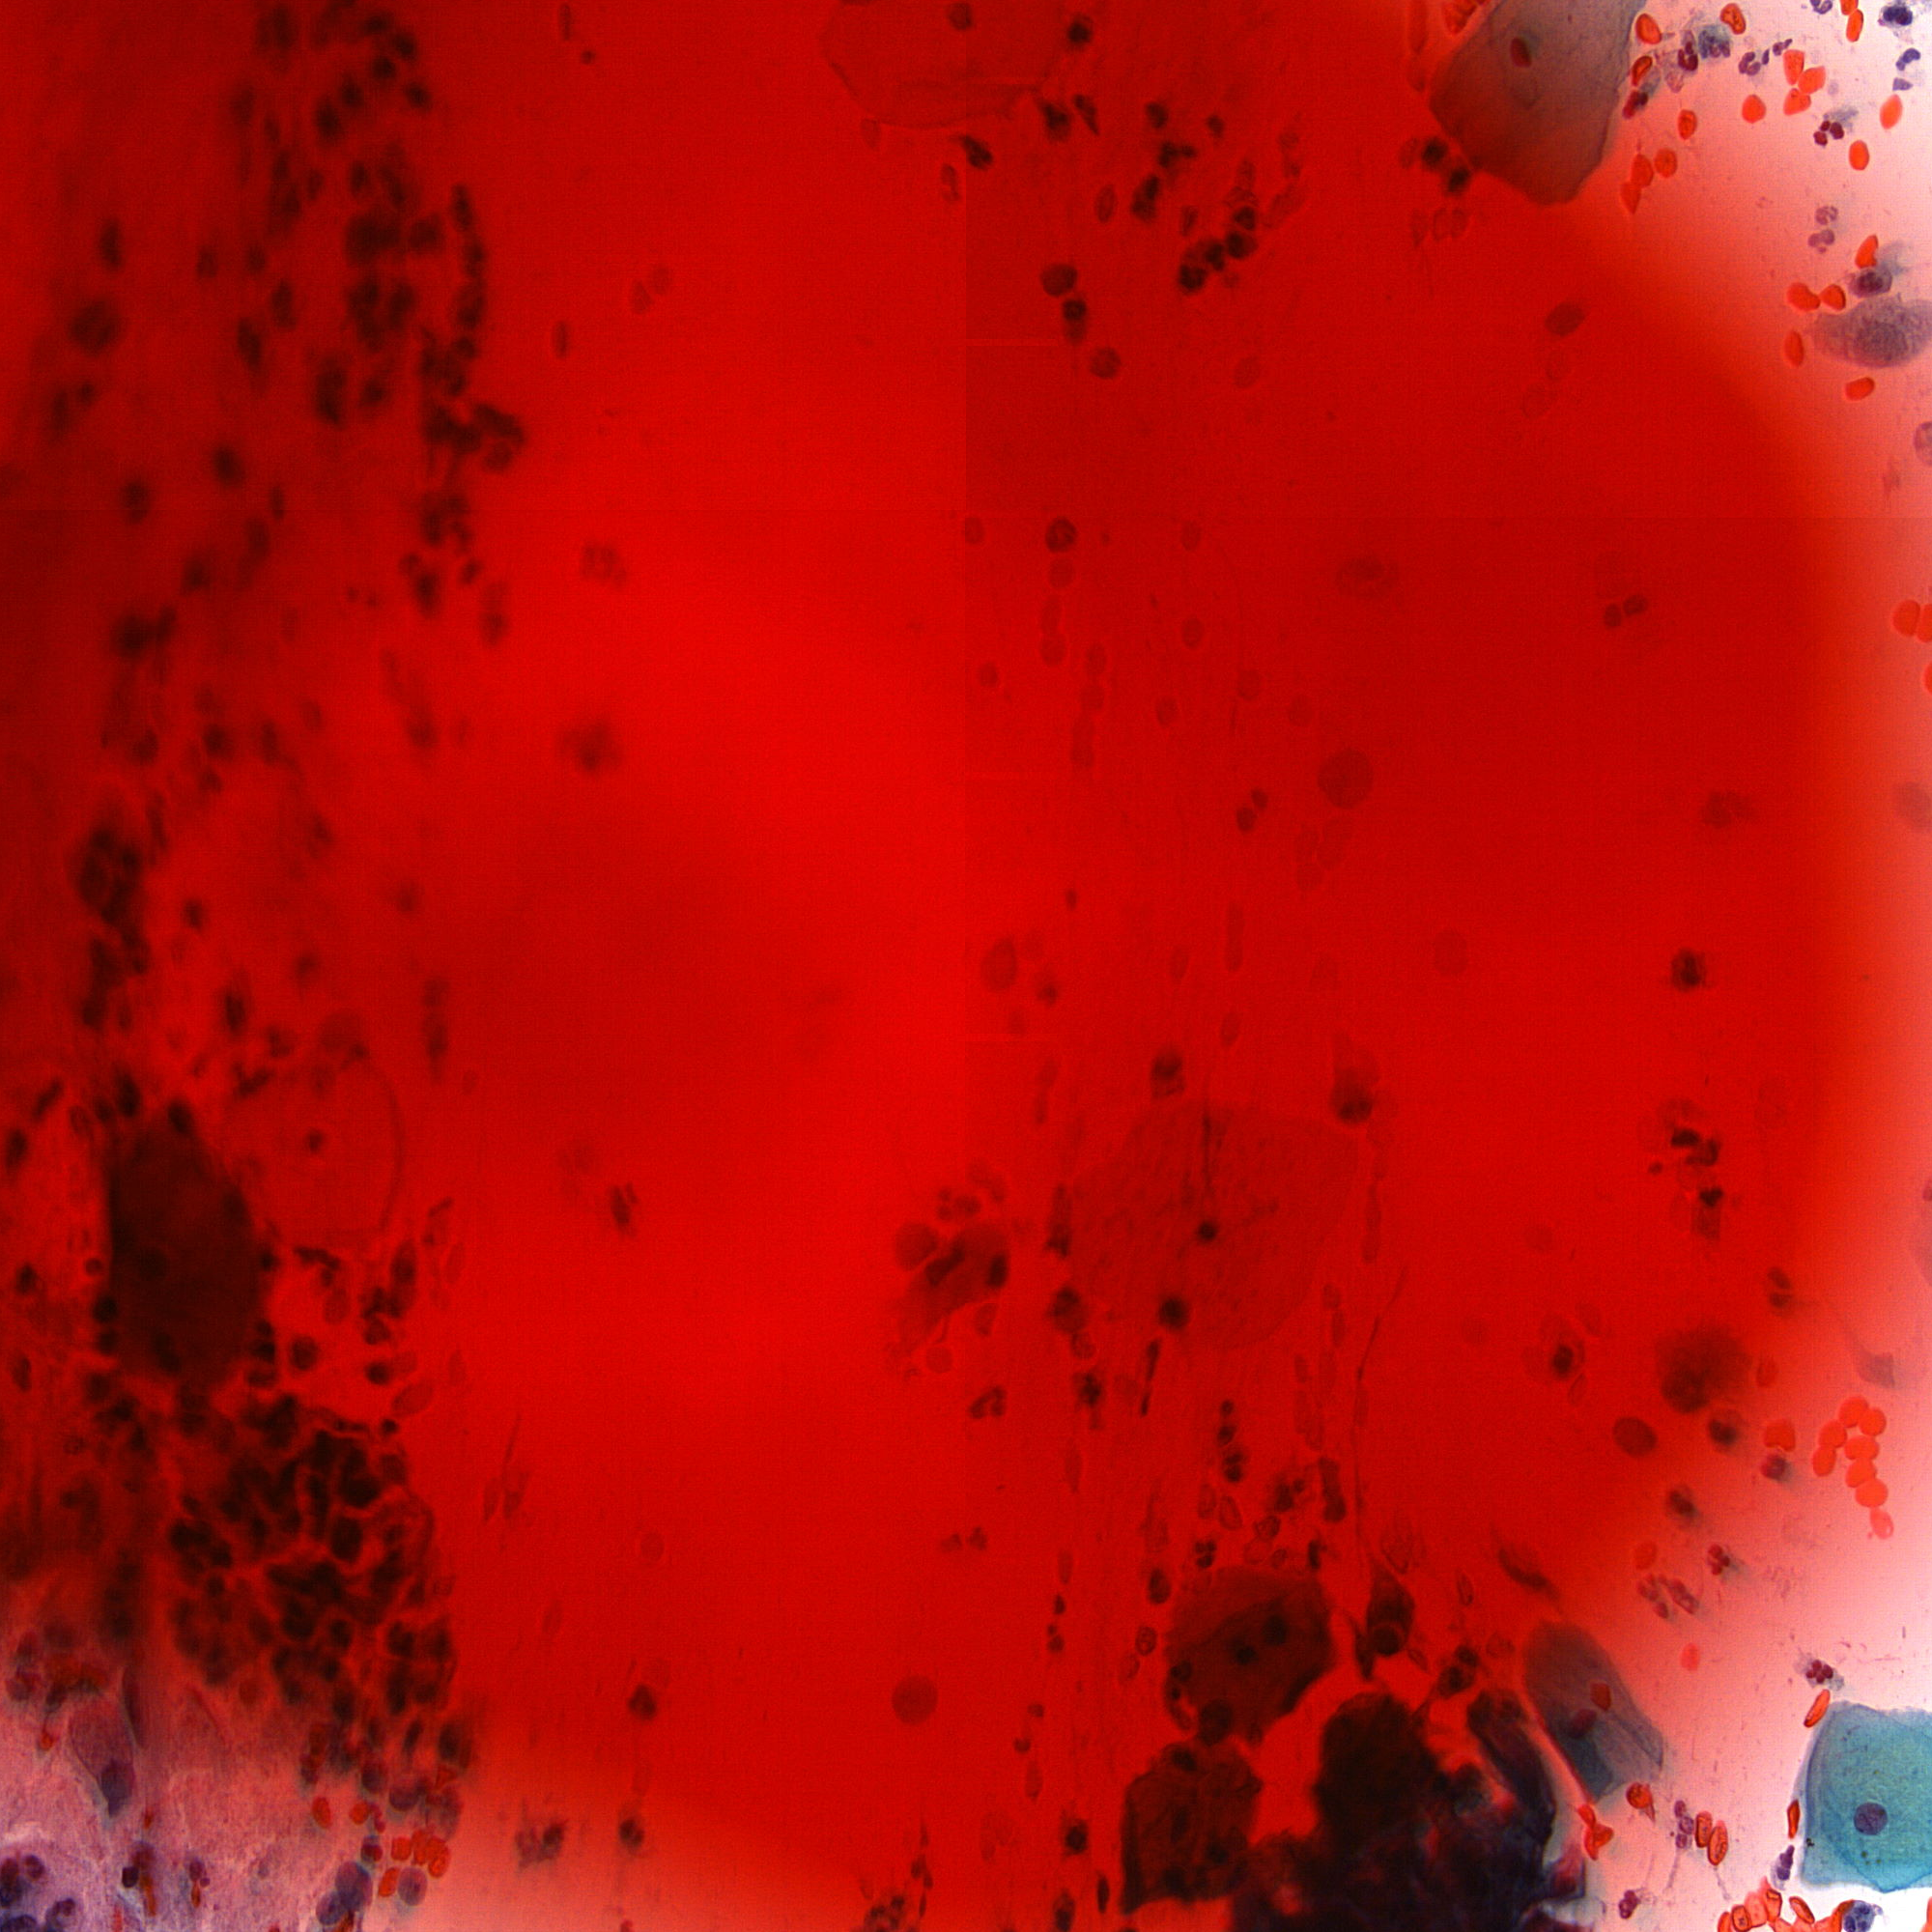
Conventional Pap smear, Papanicolaou stain, scanned with a 20x objective.
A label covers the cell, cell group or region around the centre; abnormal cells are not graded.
Classified as unsuitable for assessment.